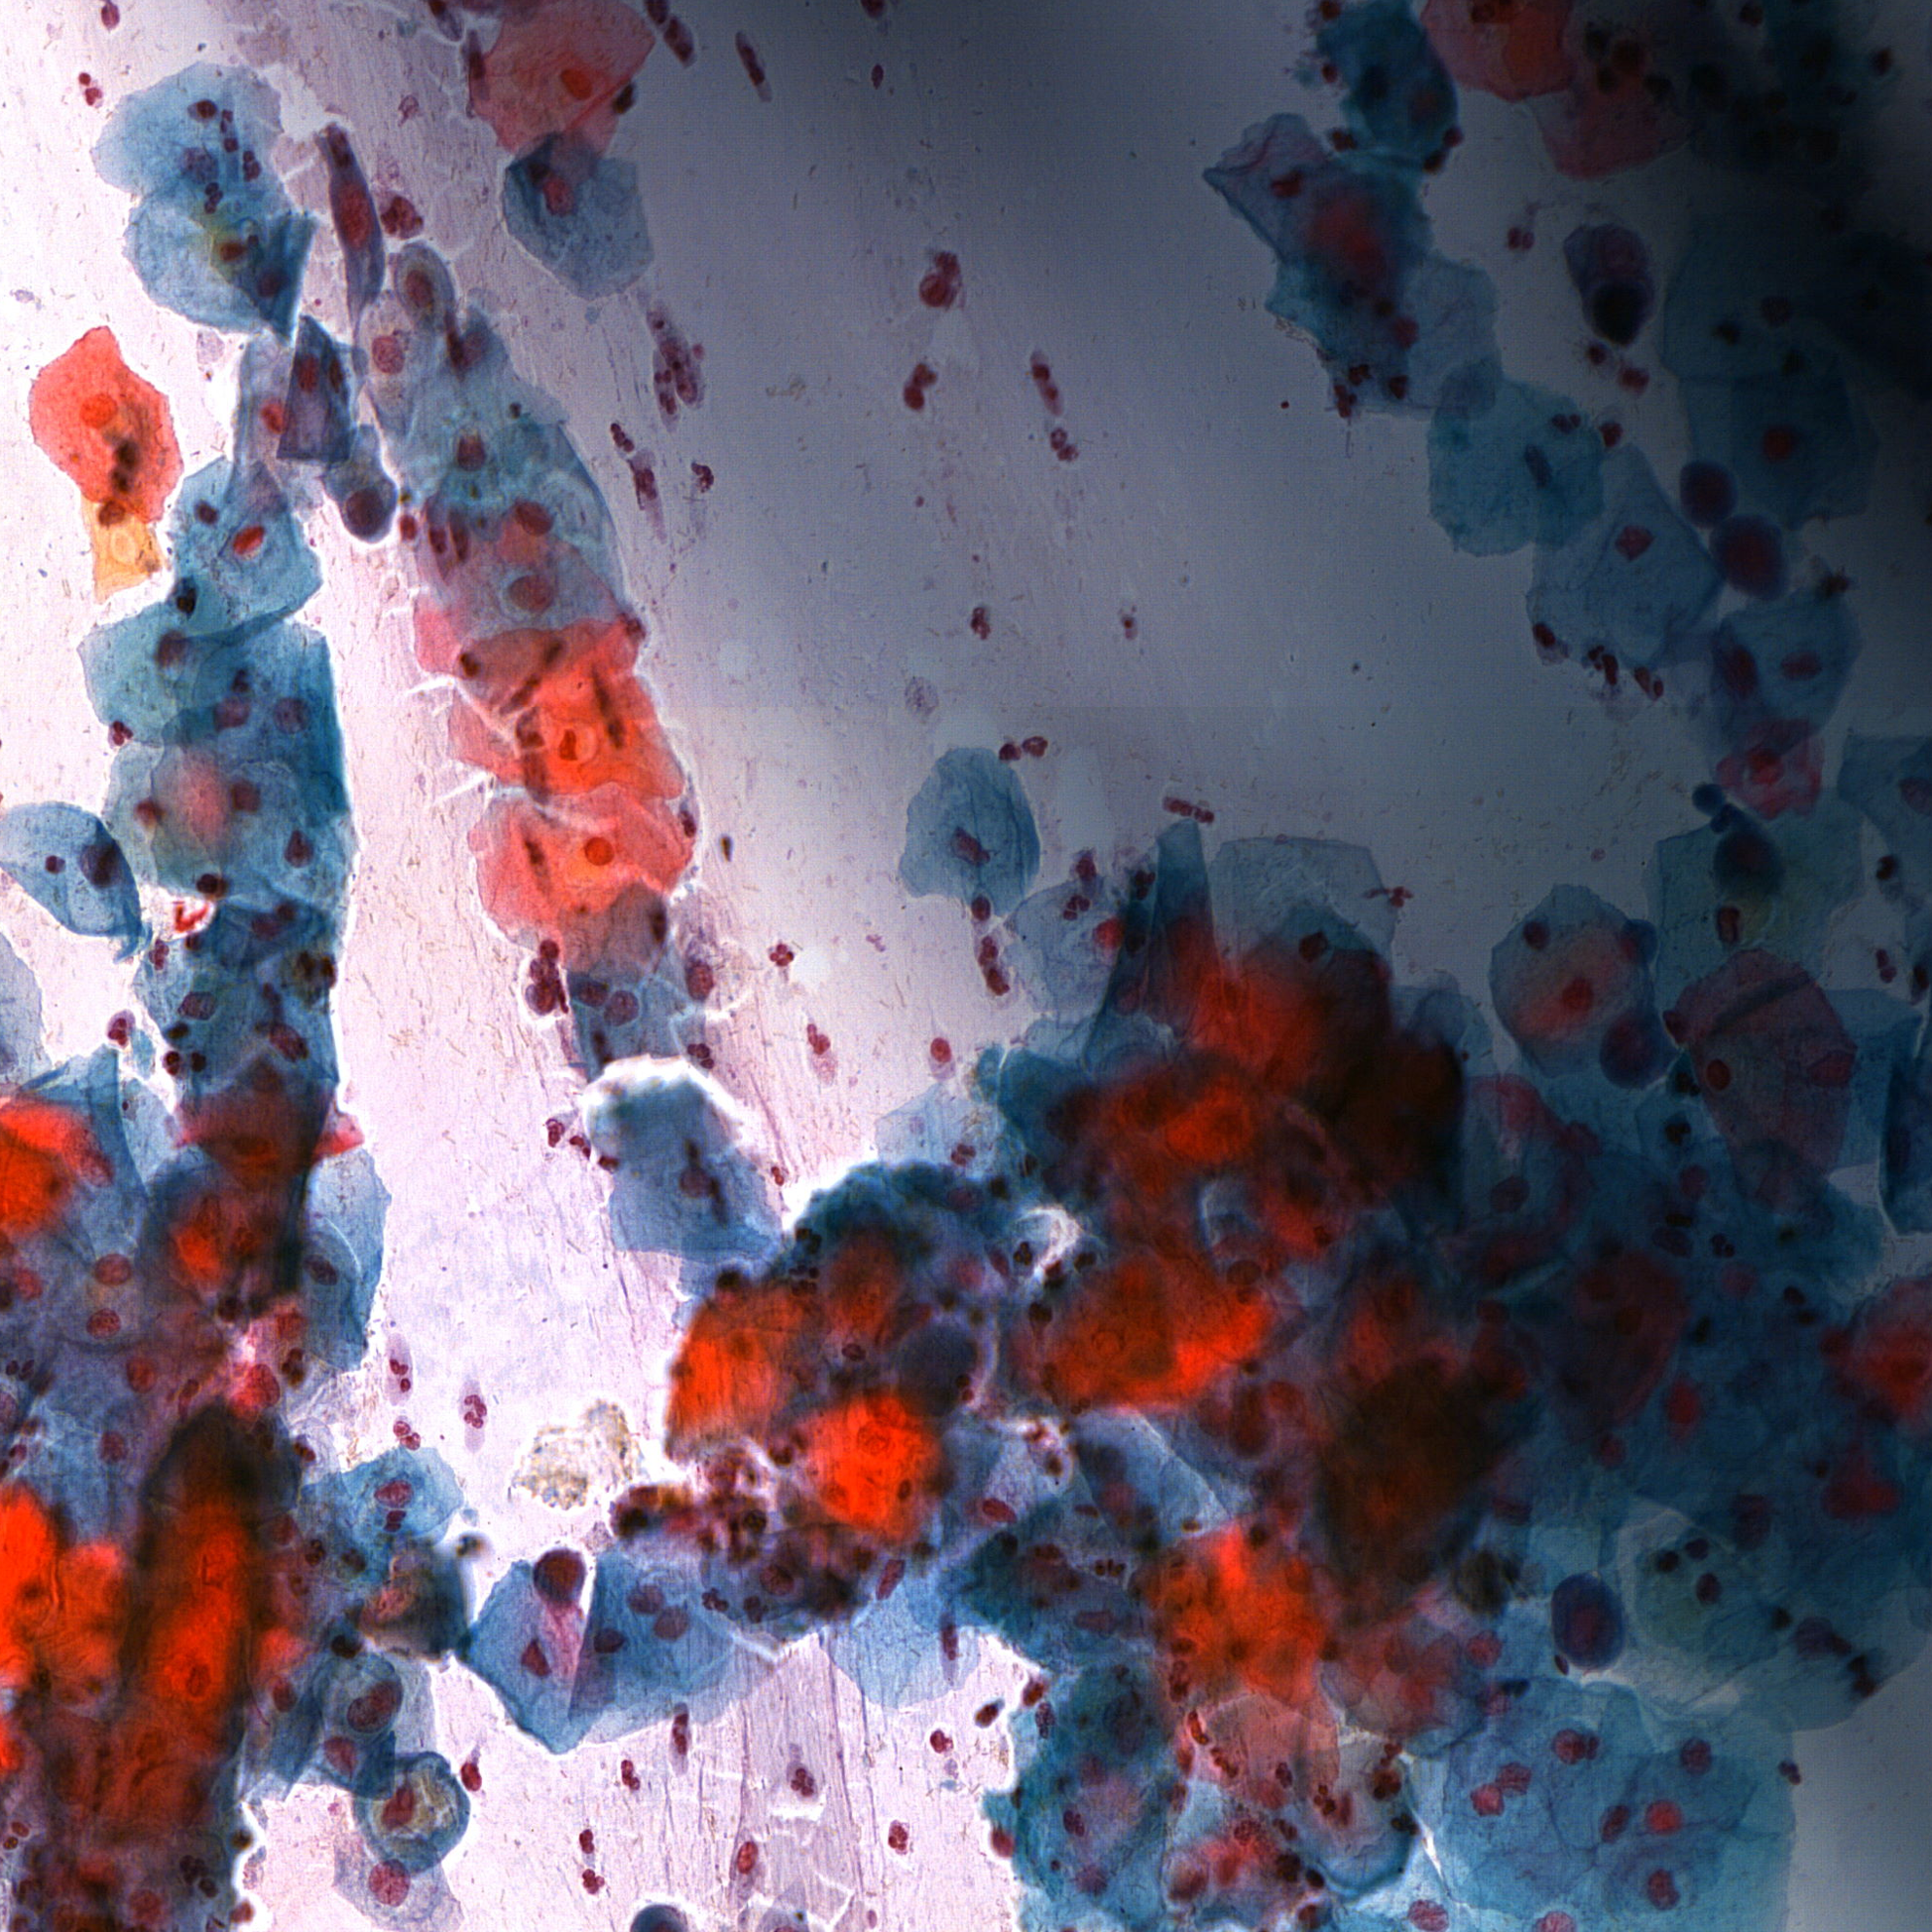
Digitized Pap smear, conventional preparation.
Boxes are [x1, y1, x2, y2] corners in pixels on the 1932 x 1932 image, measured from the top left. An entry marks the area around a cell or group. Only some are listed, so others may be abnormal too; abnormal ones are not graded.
Negative for intraepithelial lesion or malignancy (NILM) at [1062, 1438, 1459, 1862]
Negative for intraepithelial lesion or malignancy (NILM) at [1474, 1594, 1705, 1806]
Negative for intraepithelial lesion or malignancy (NILM) at [923, 1542, 1246, 1868]
Epithelial cell abnormality at [224, 1738, 444, 1932]